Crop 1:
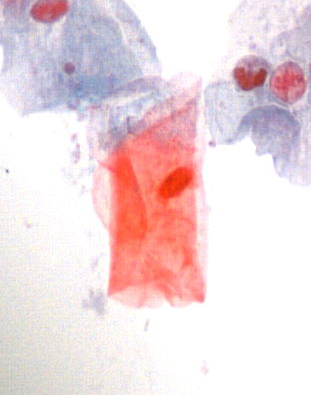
Papanicolaou-stained cervical smear.
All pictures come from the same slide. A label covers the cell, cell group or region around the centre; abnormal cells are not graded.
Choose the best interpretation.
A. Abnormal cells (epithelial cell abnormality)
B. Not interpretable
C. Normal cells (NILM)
C. Normal cells (NILM)
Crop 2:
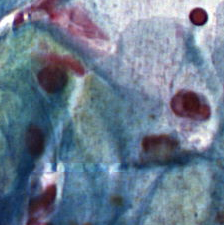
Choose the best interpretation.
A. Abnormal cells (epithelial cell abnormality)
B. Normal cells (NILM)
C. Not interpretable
B. Normal cells (NILM)
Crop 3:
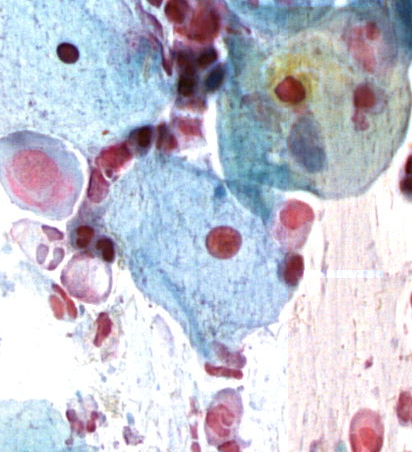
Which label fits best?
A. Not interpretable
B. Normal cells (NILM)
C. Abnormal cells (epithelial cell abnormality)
C. Abnormal cells (epithelial cell abnormality)